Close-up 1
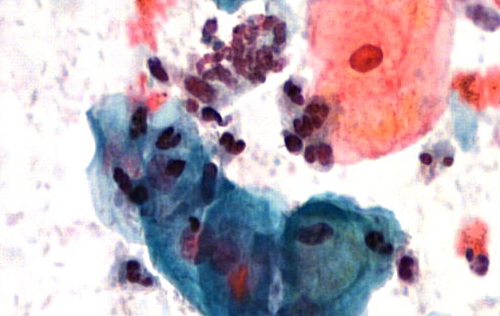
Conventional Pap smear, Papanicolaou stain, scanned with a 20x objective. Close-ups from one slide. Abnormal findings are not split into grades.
Interpretation: normal, NILM.
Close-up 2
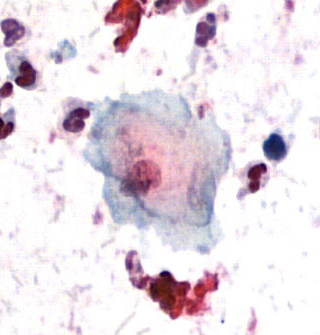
Normal, NILM.
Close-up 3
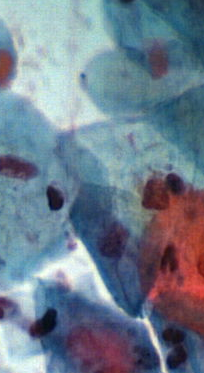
Seen here: normal, NILM.
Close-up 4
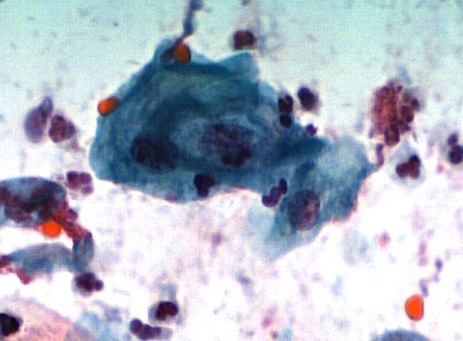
Epithelial cell abnormality.
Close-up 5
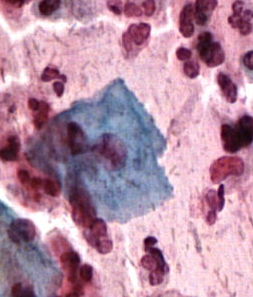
Read as normal, NILM.
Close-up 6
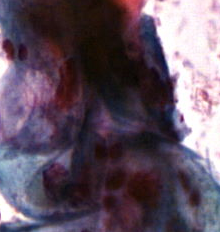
Classified as epithelial cell abnormality.